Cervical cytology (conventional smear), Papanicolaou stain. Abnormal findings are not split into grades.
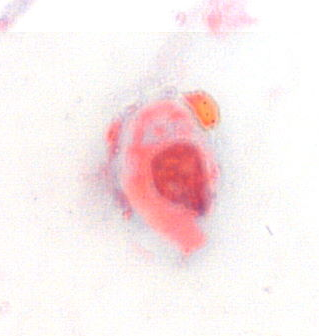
{"screening_result": "abnormal cells (epithelial cell abnormality)"}